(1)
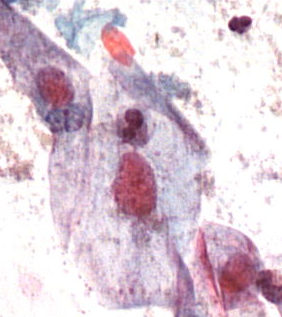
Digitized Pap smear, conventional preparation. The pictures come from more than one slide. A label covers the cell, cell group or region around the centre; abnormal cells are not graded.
Screening result: abnormal cells (epithelial cell abnormality)
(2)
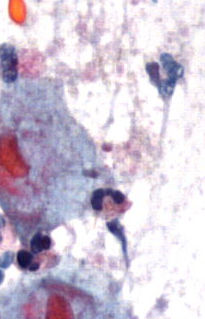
Screening result: not suitable for evaluation
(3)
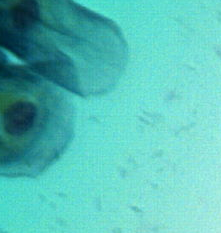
Screening result: not suitable for evaluation
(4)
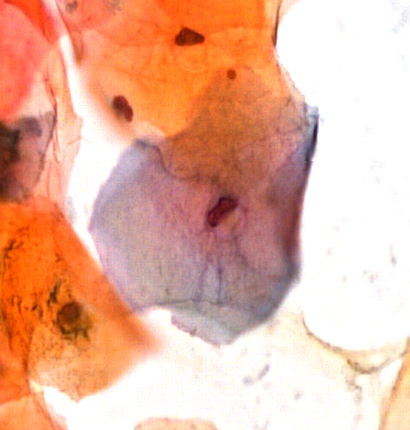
Screening result: negative for intraepithelial lesion or malignancy (NILM)